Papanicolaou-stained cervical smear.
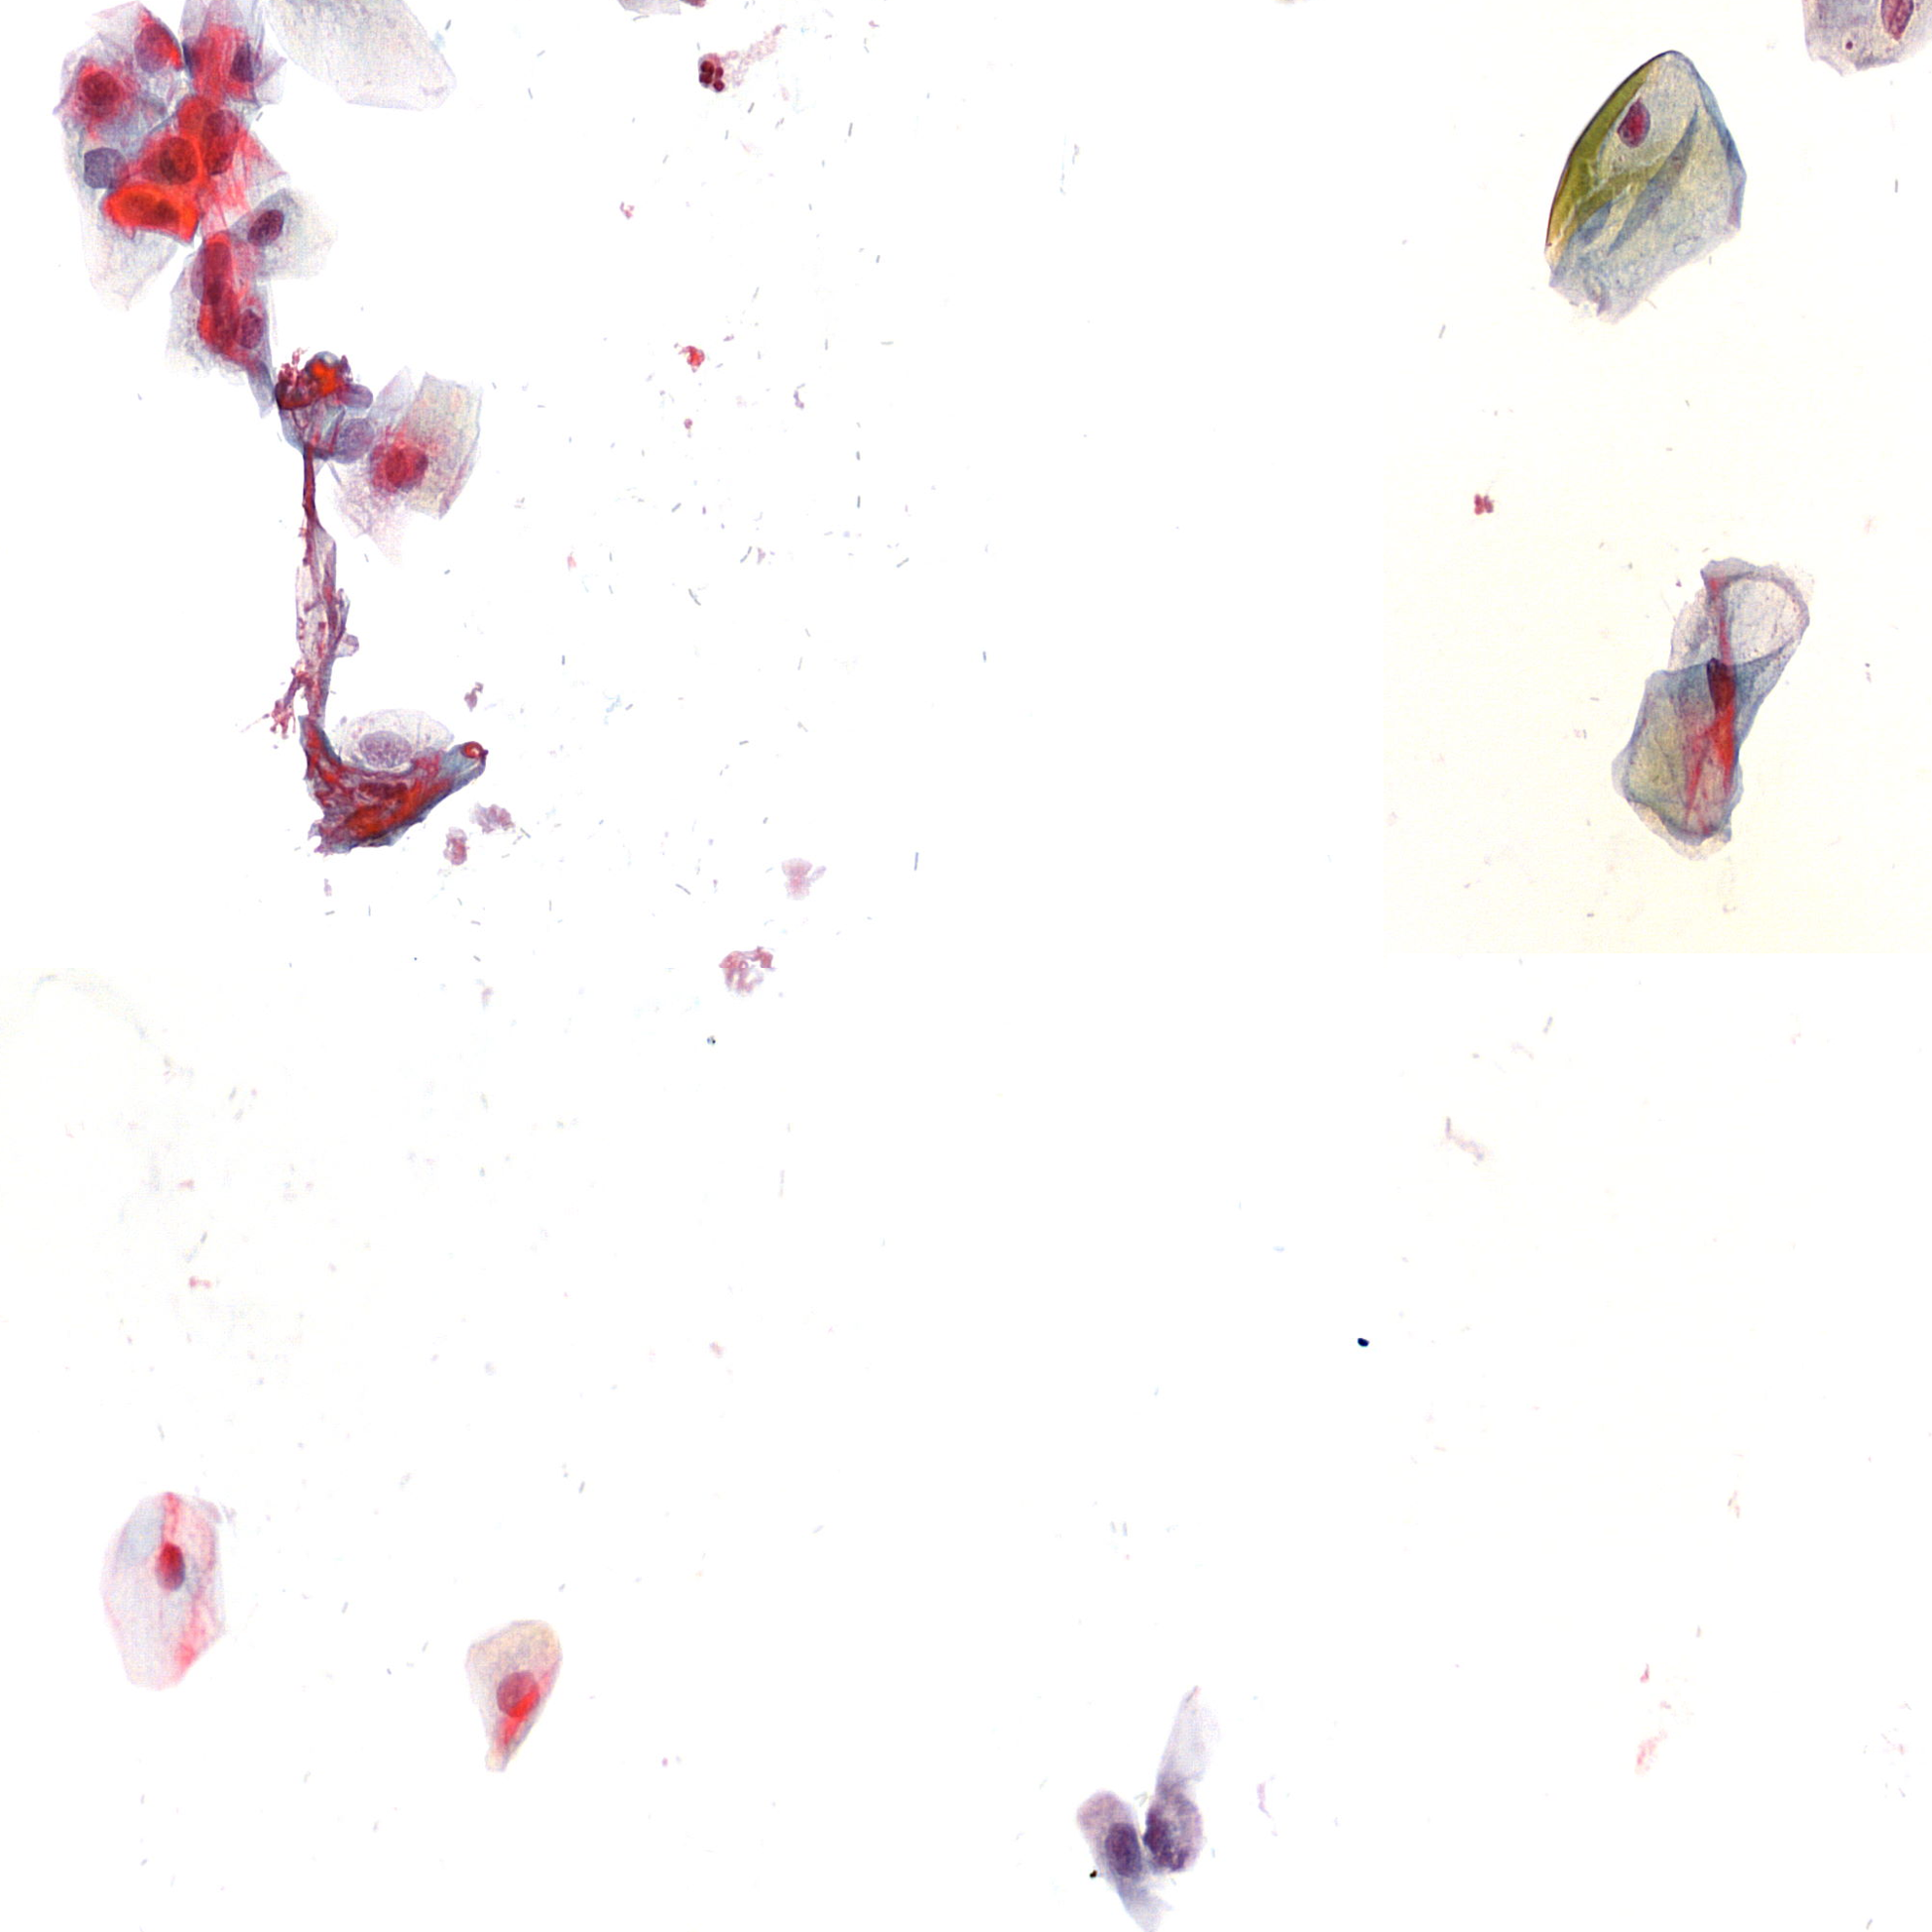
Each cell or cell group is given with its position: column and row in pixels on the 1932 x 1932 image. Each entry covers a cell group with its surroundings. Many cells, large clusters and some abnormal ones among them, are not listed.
1. Normal cells (NILM): column 1652, row 174
2. Normal cells (NILM): column 1716, row 703
3. Epithelial cell abnormality: column 378, row 816
4. Normal cells (NILM): column 180, row 1564
5. Normal cells (NILM): column 521, row 1673